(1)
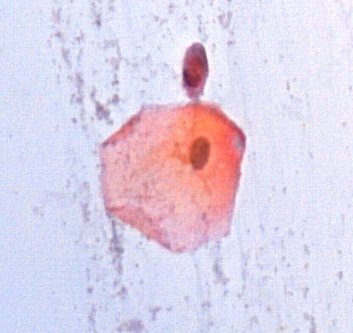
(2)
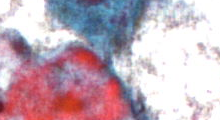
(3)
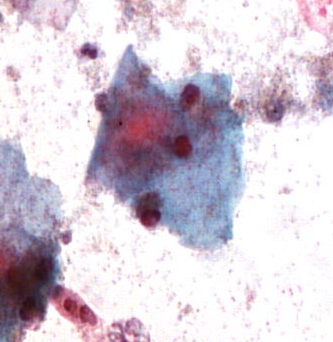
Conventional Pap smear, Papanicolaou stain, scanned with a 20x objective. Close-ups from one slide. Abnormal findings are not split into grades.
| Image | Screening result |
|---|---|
| 1 | normal, NILM |
| 2 | not interpretable |
| 3 | normal, NILM |